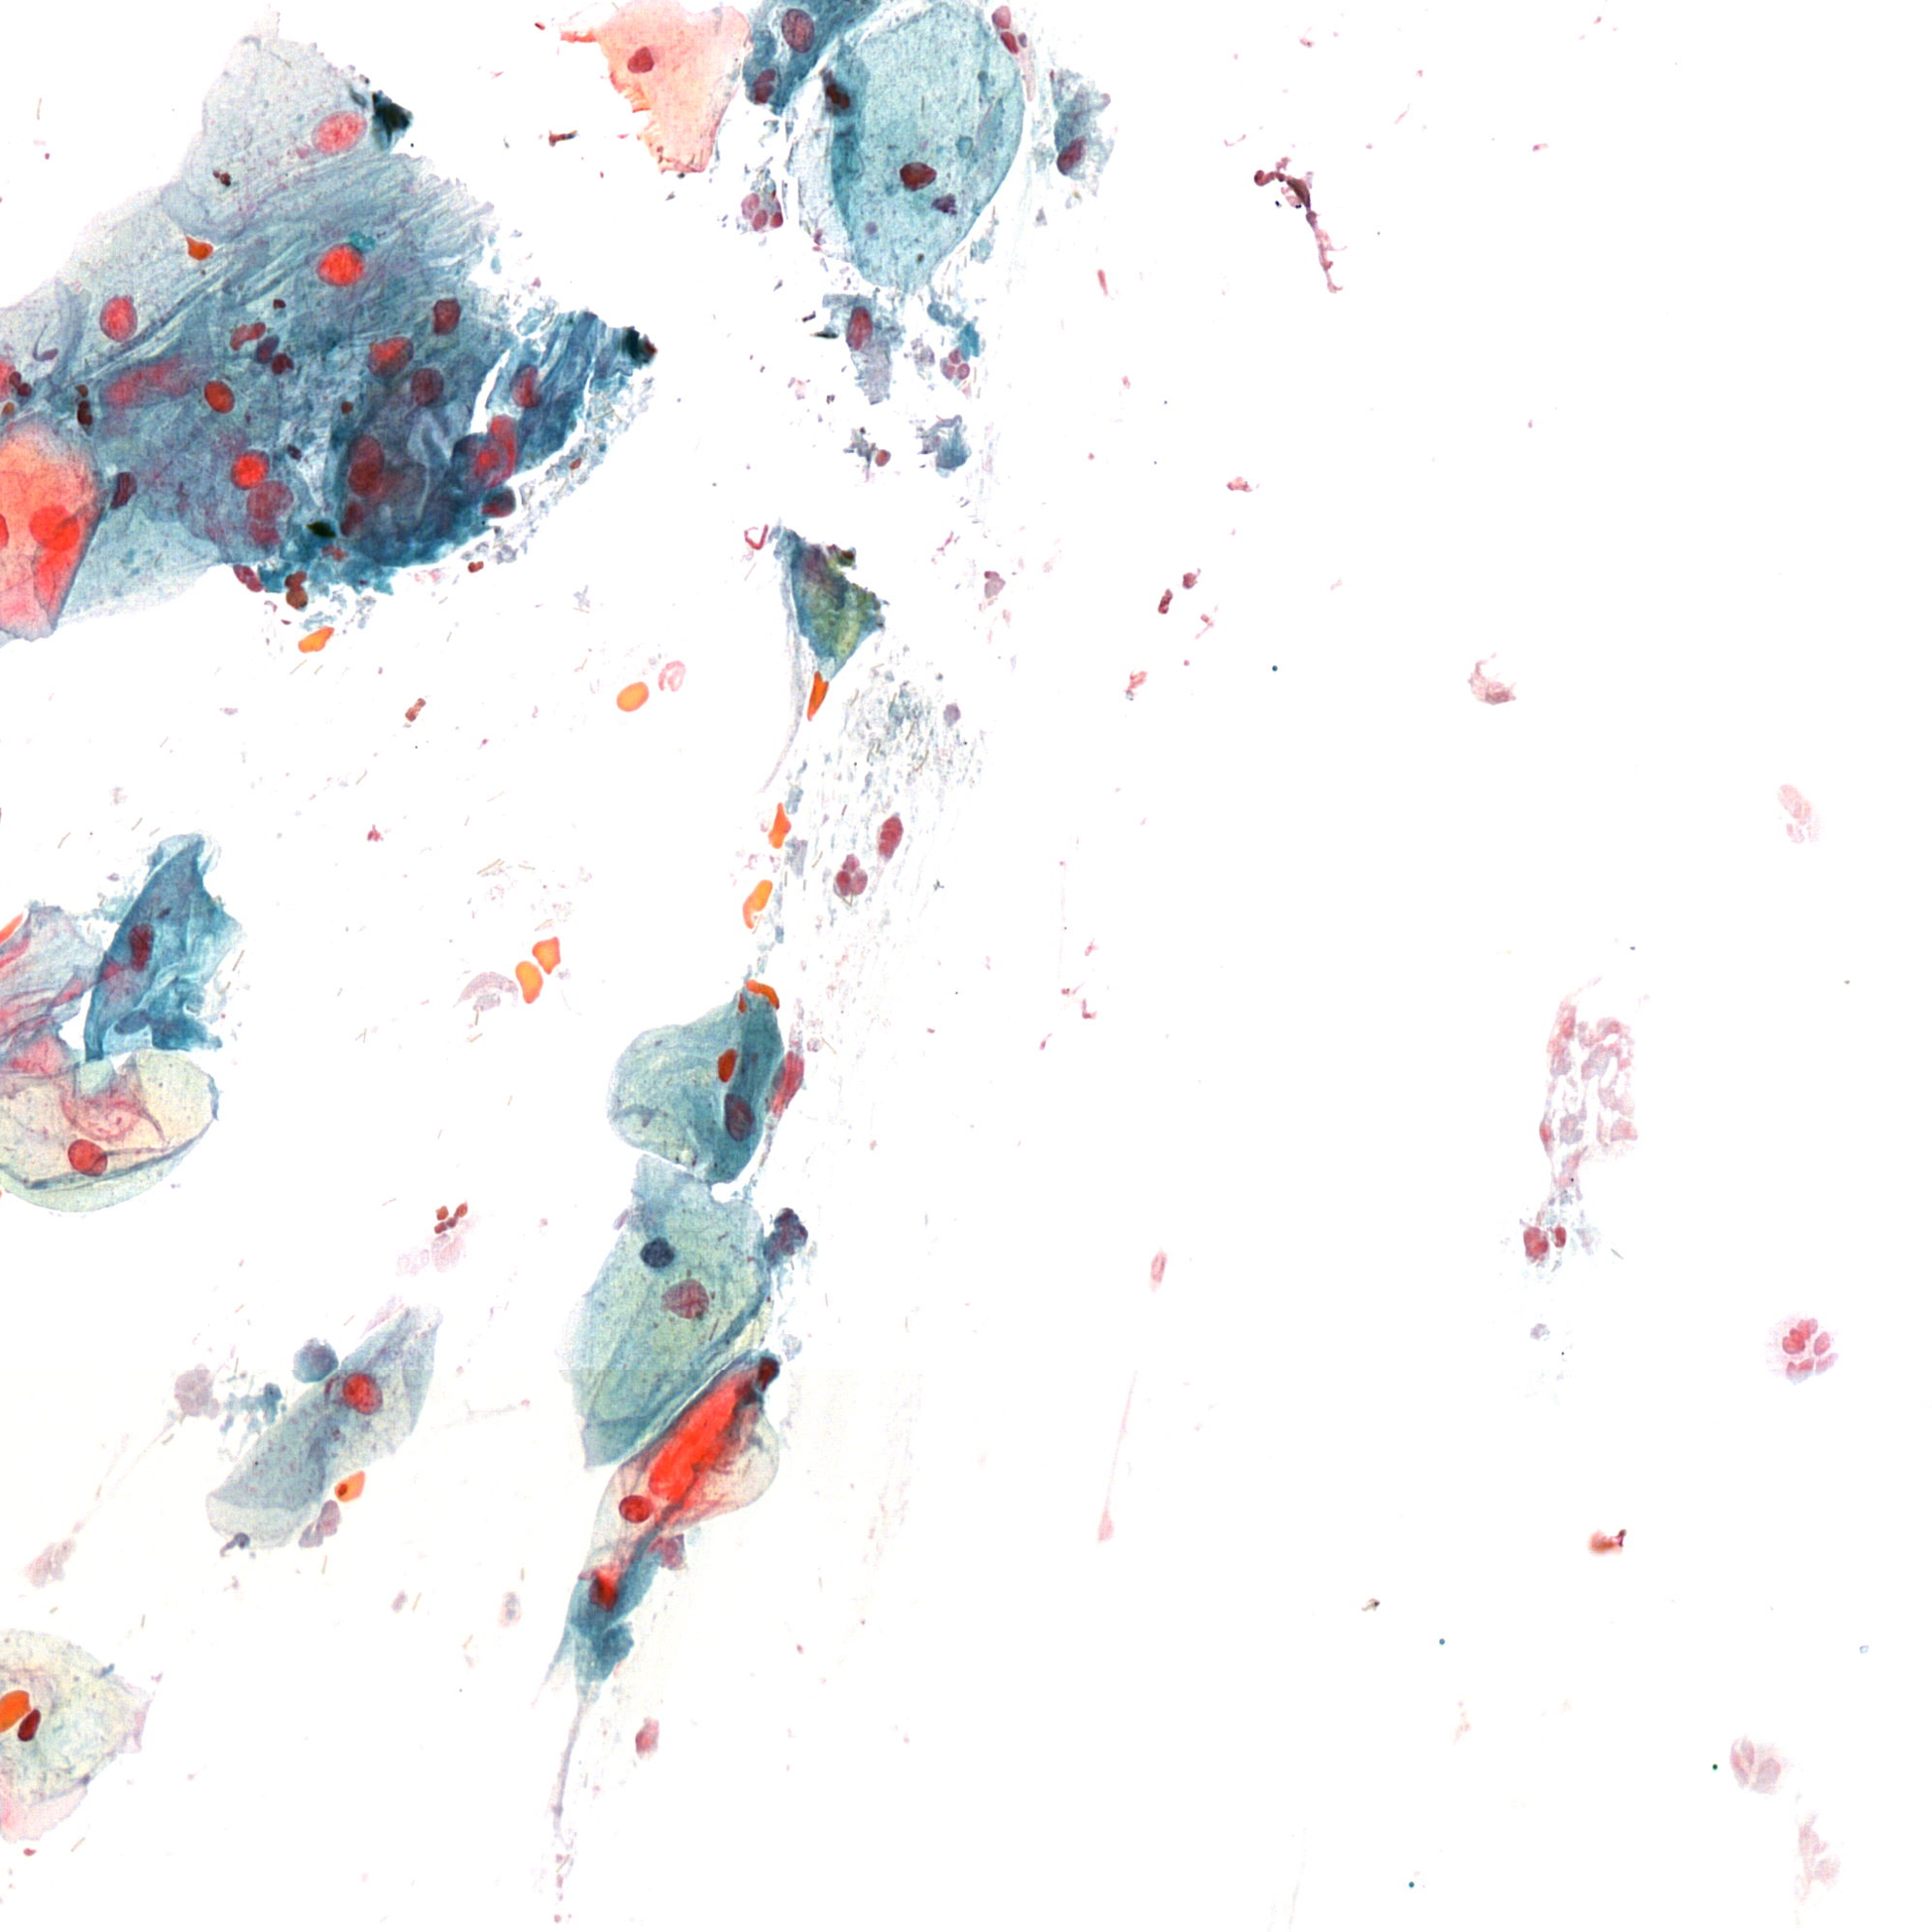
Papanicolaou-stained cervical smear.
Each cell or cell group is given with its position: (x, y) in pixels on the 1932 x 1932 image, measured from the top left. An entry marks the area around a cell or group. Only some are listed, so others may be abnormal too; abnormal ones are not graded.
Abnormal cells (epithelial cell abnormality): (165, 947); (707, 1087)
No epithelial abnormality (NILM): (832, 13); (358, 1405); (293, 1476)